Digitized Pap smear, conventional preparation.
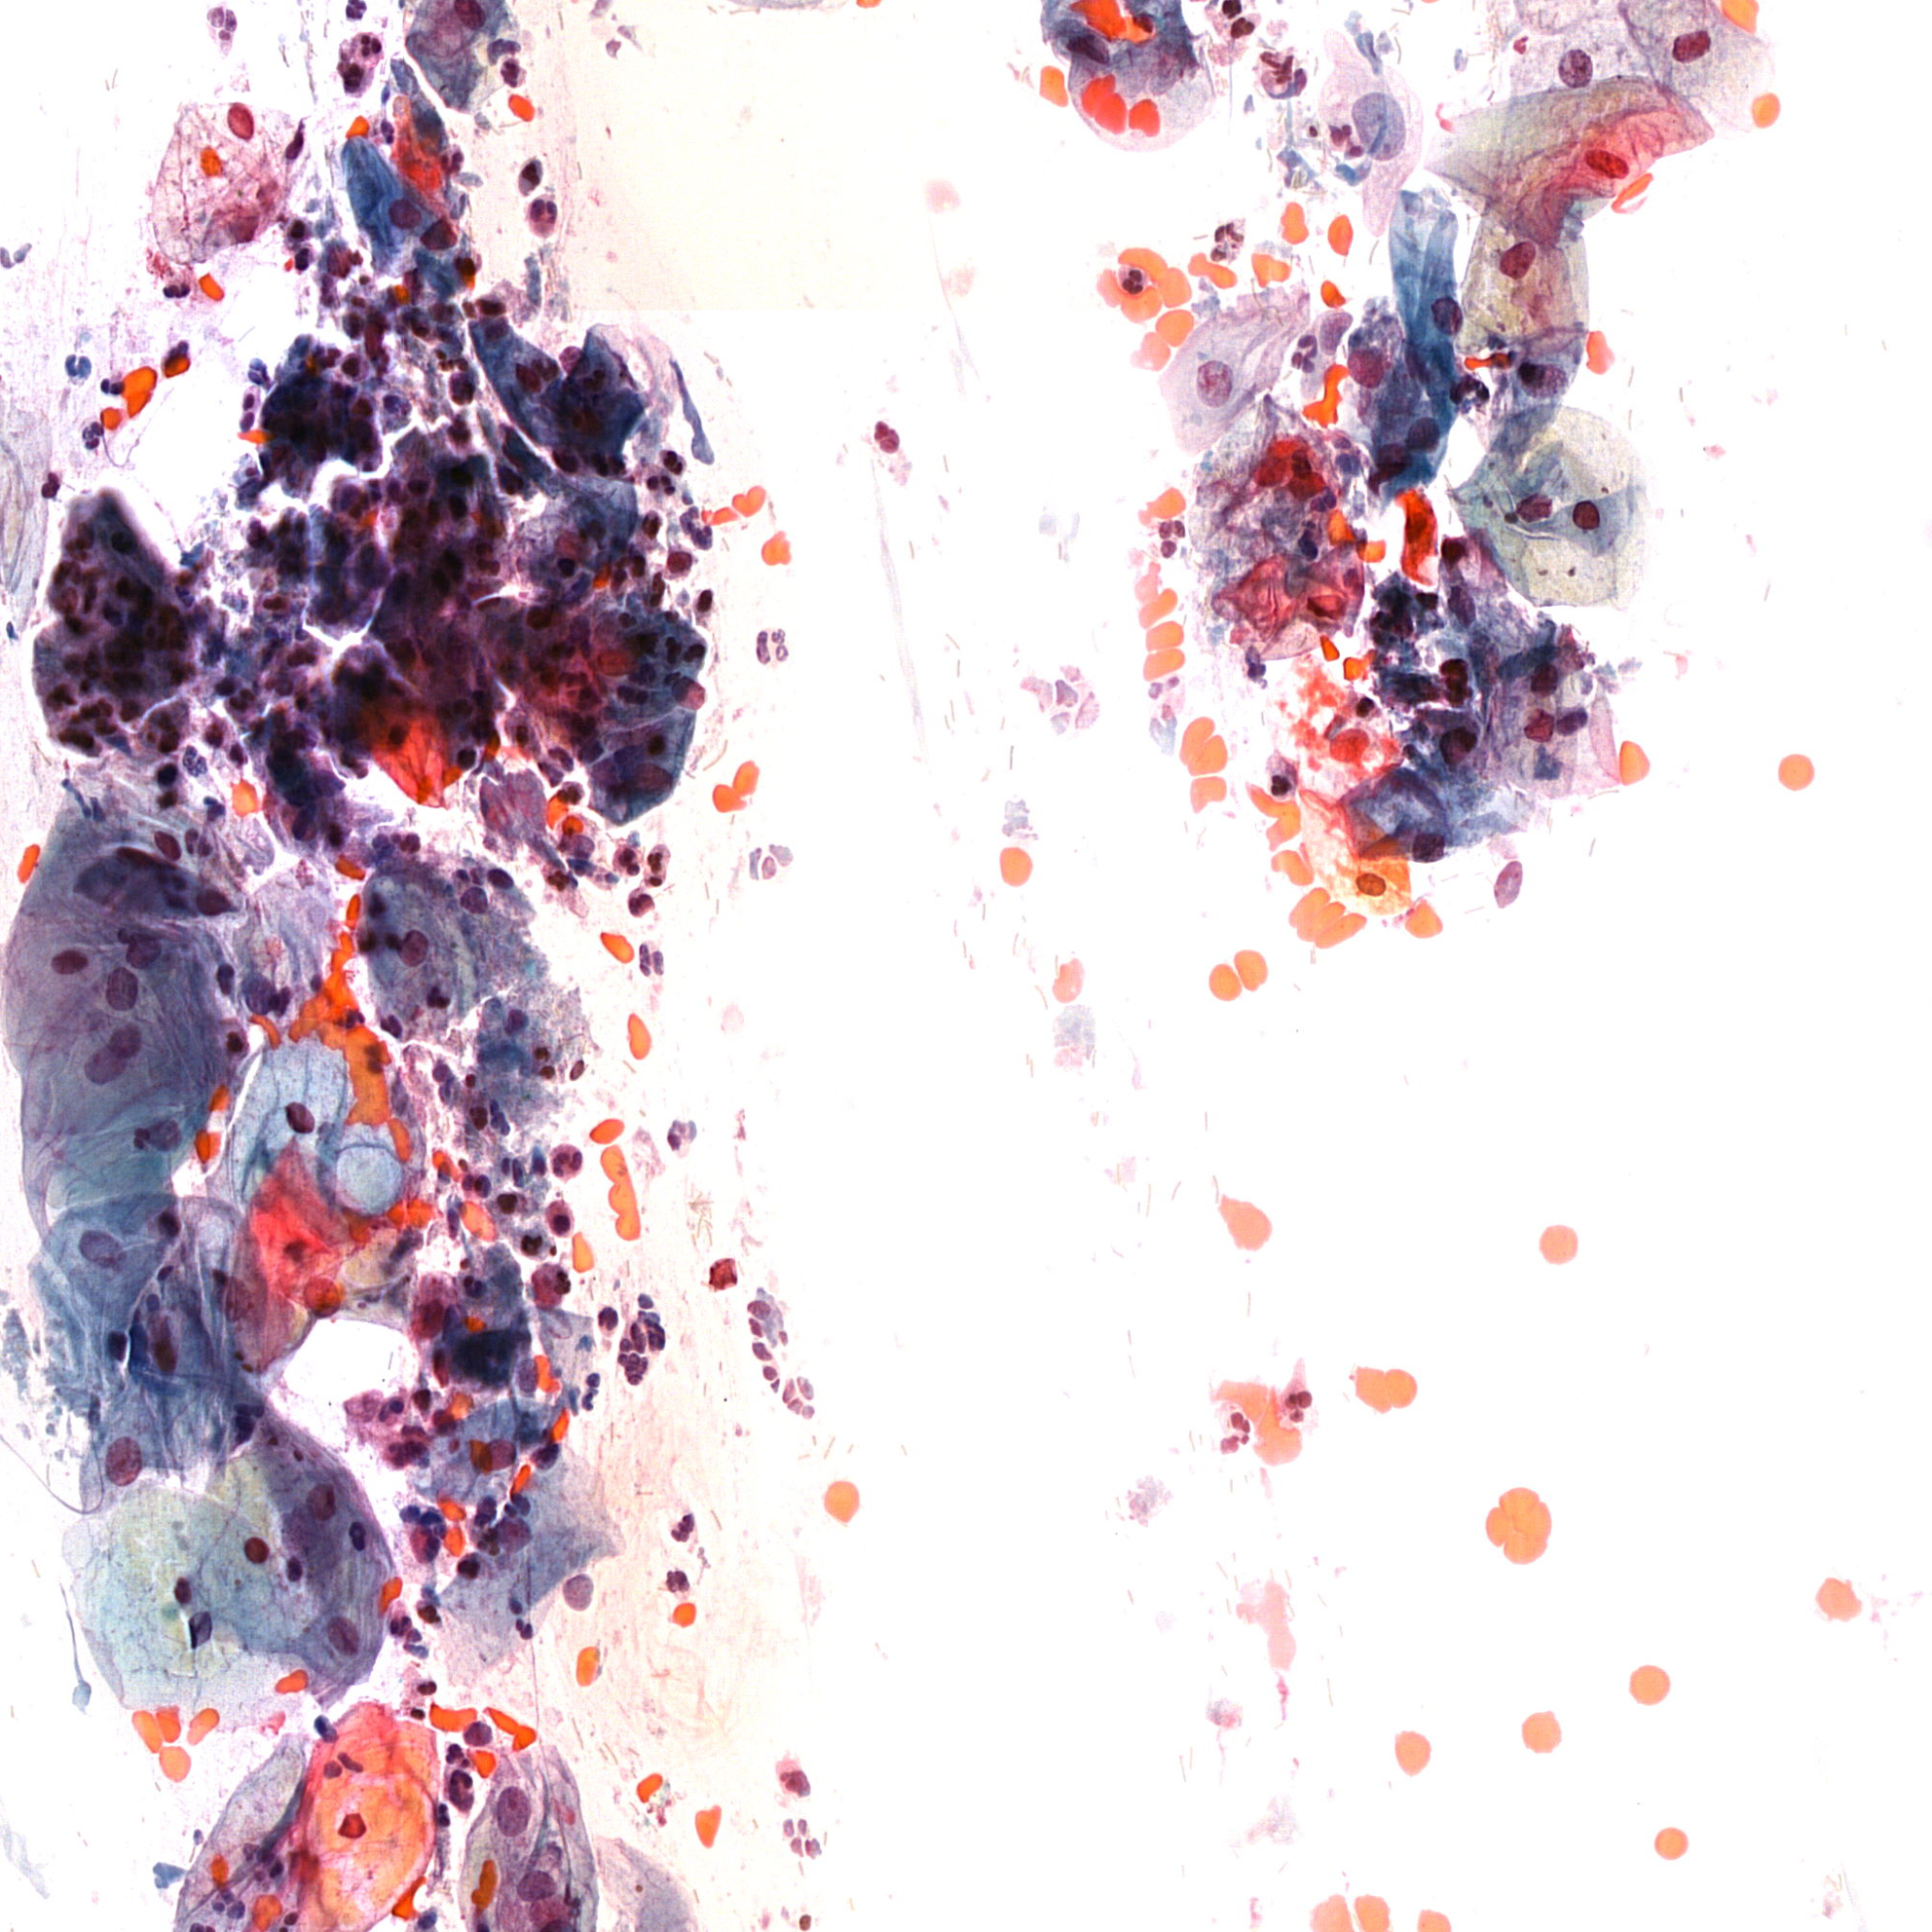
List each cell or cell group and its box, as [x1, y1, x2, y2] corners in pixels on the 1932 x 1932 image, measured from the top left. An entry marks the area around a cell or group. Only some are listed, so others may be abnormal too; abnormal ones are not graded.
- [118, 1772, 361, 1932]: epithelial cell abnormality